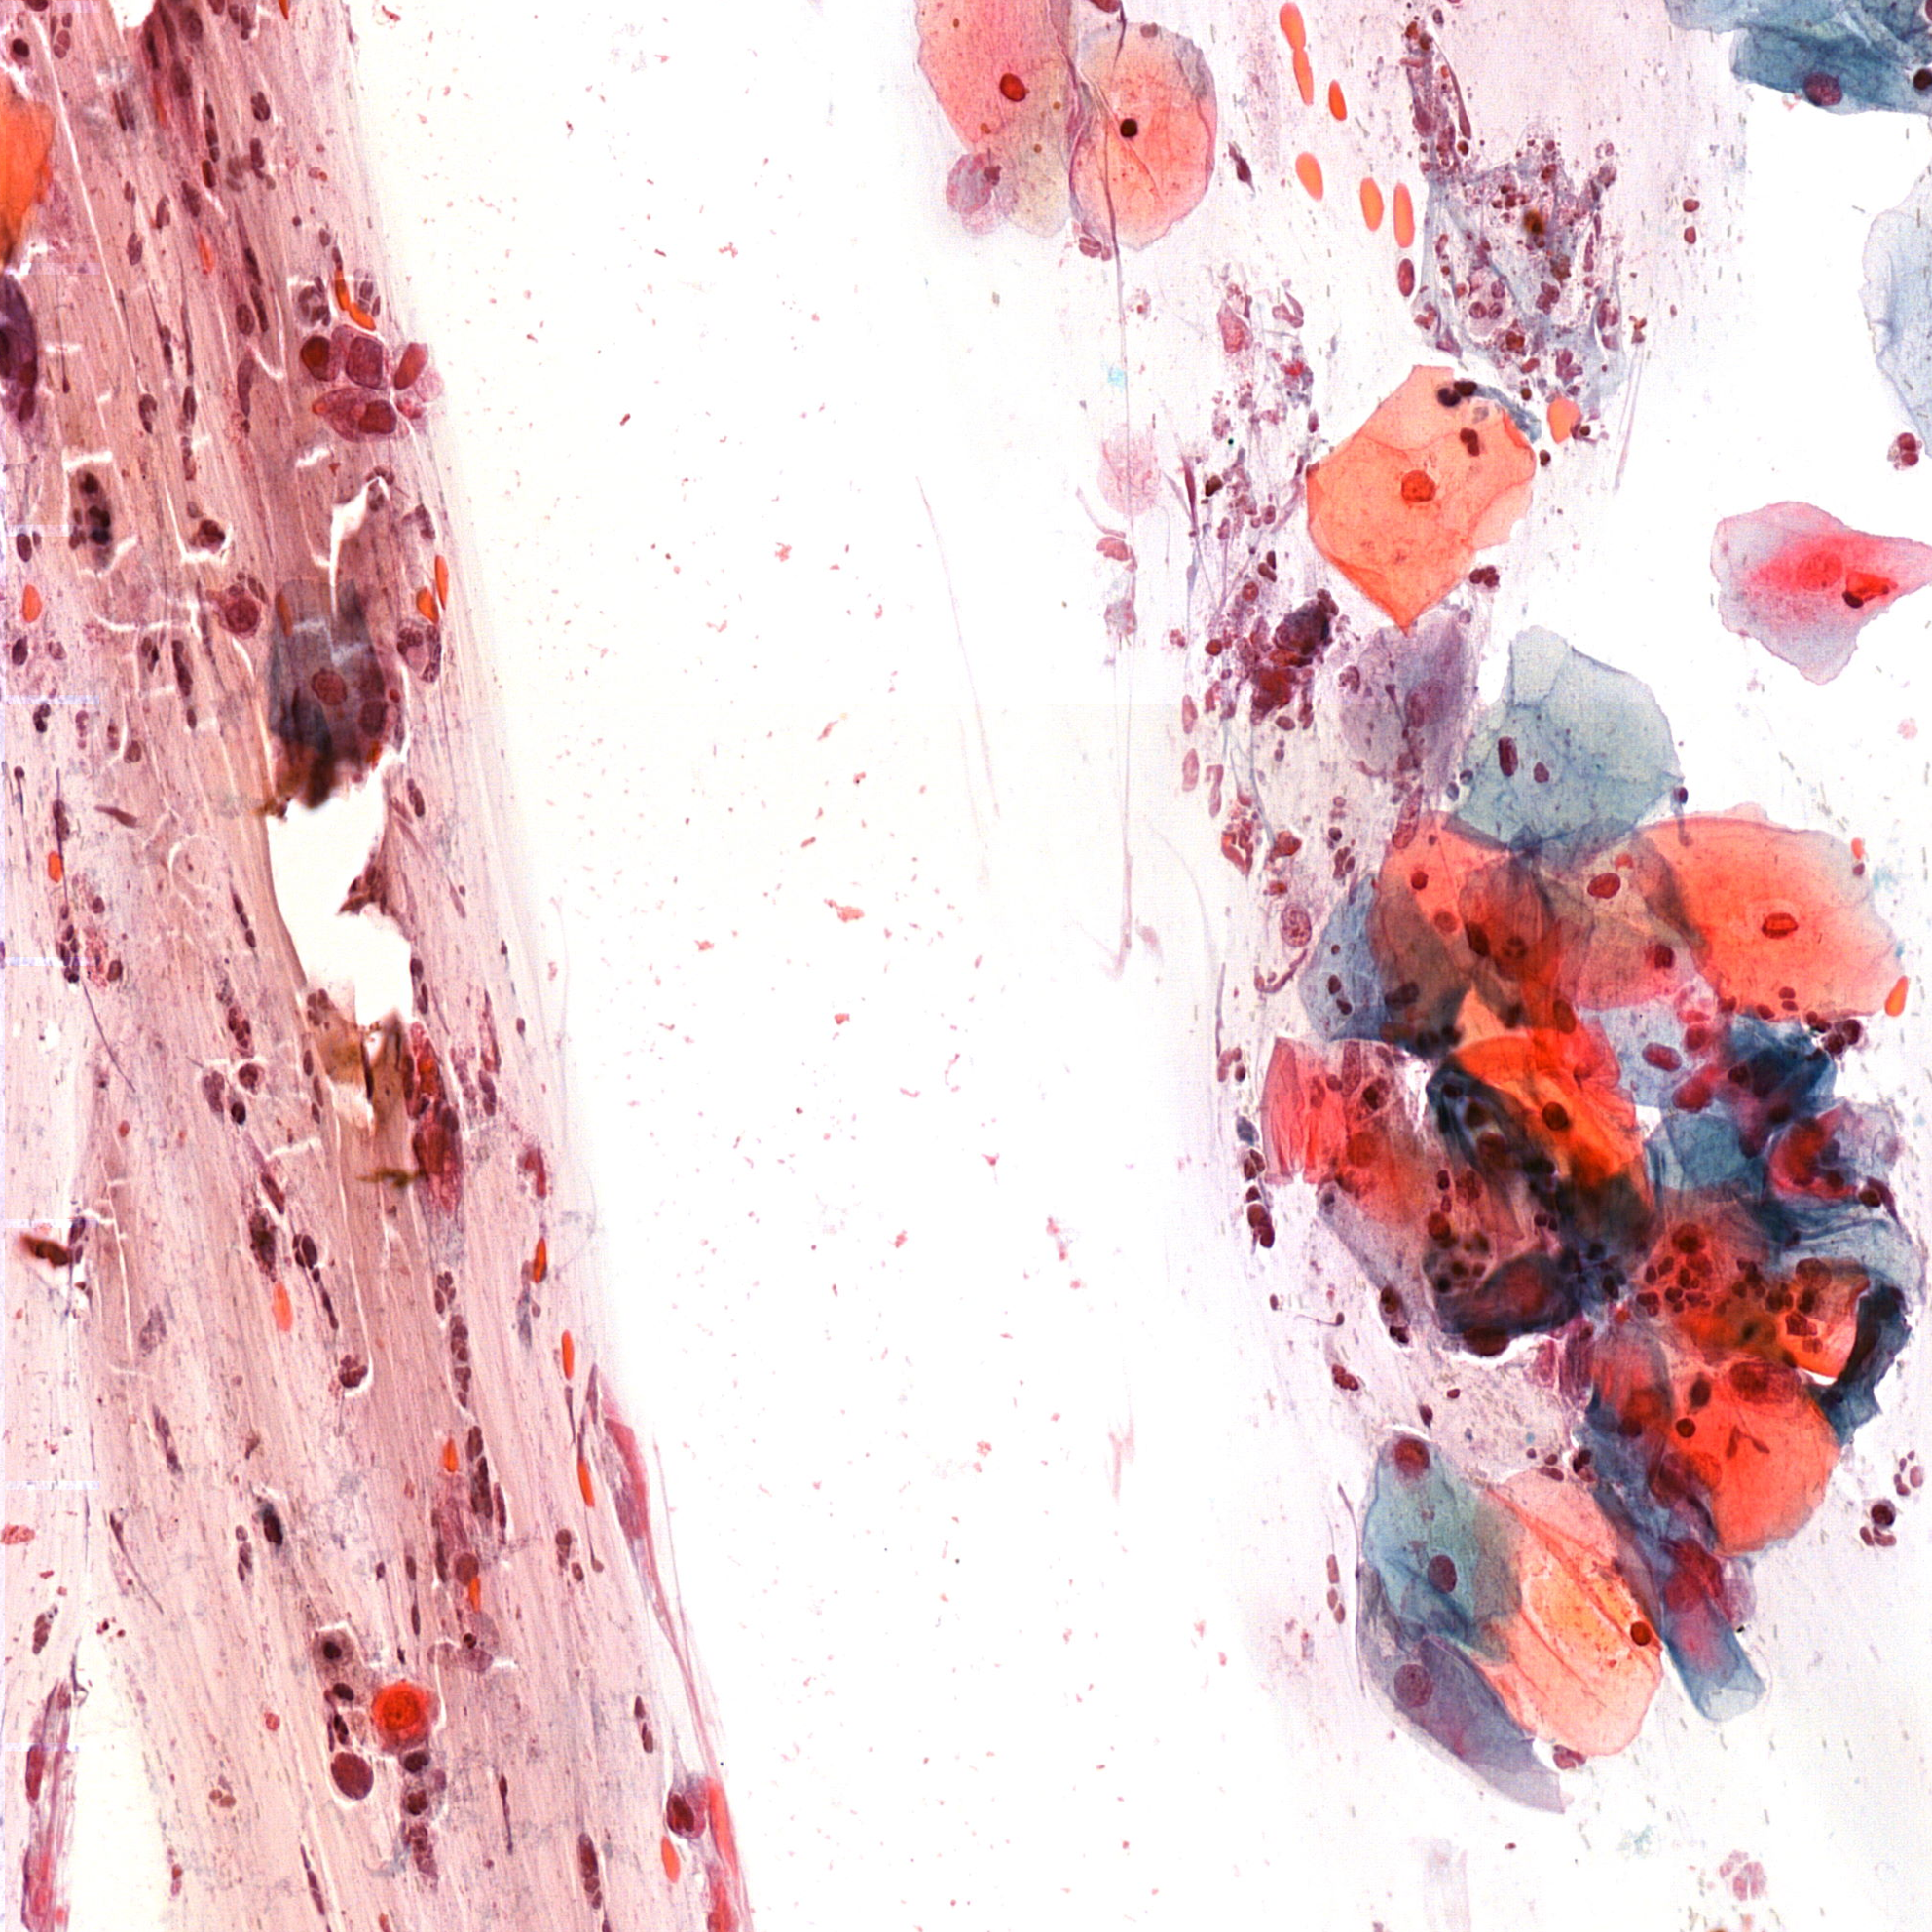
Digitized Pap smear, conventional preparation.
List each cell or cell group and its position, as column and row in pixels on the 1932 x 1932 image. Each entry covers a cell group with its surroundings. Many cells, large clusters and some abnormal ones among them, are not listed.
1. Normal, NILM: column 1755, row 51
2. Normal, NILM: column 1795, row 591
3. Normal, NILM: column 1407, row 703
4. Normal, NILM: column 1408, row 963
5. Normal, NILM: column 1449, row 1616